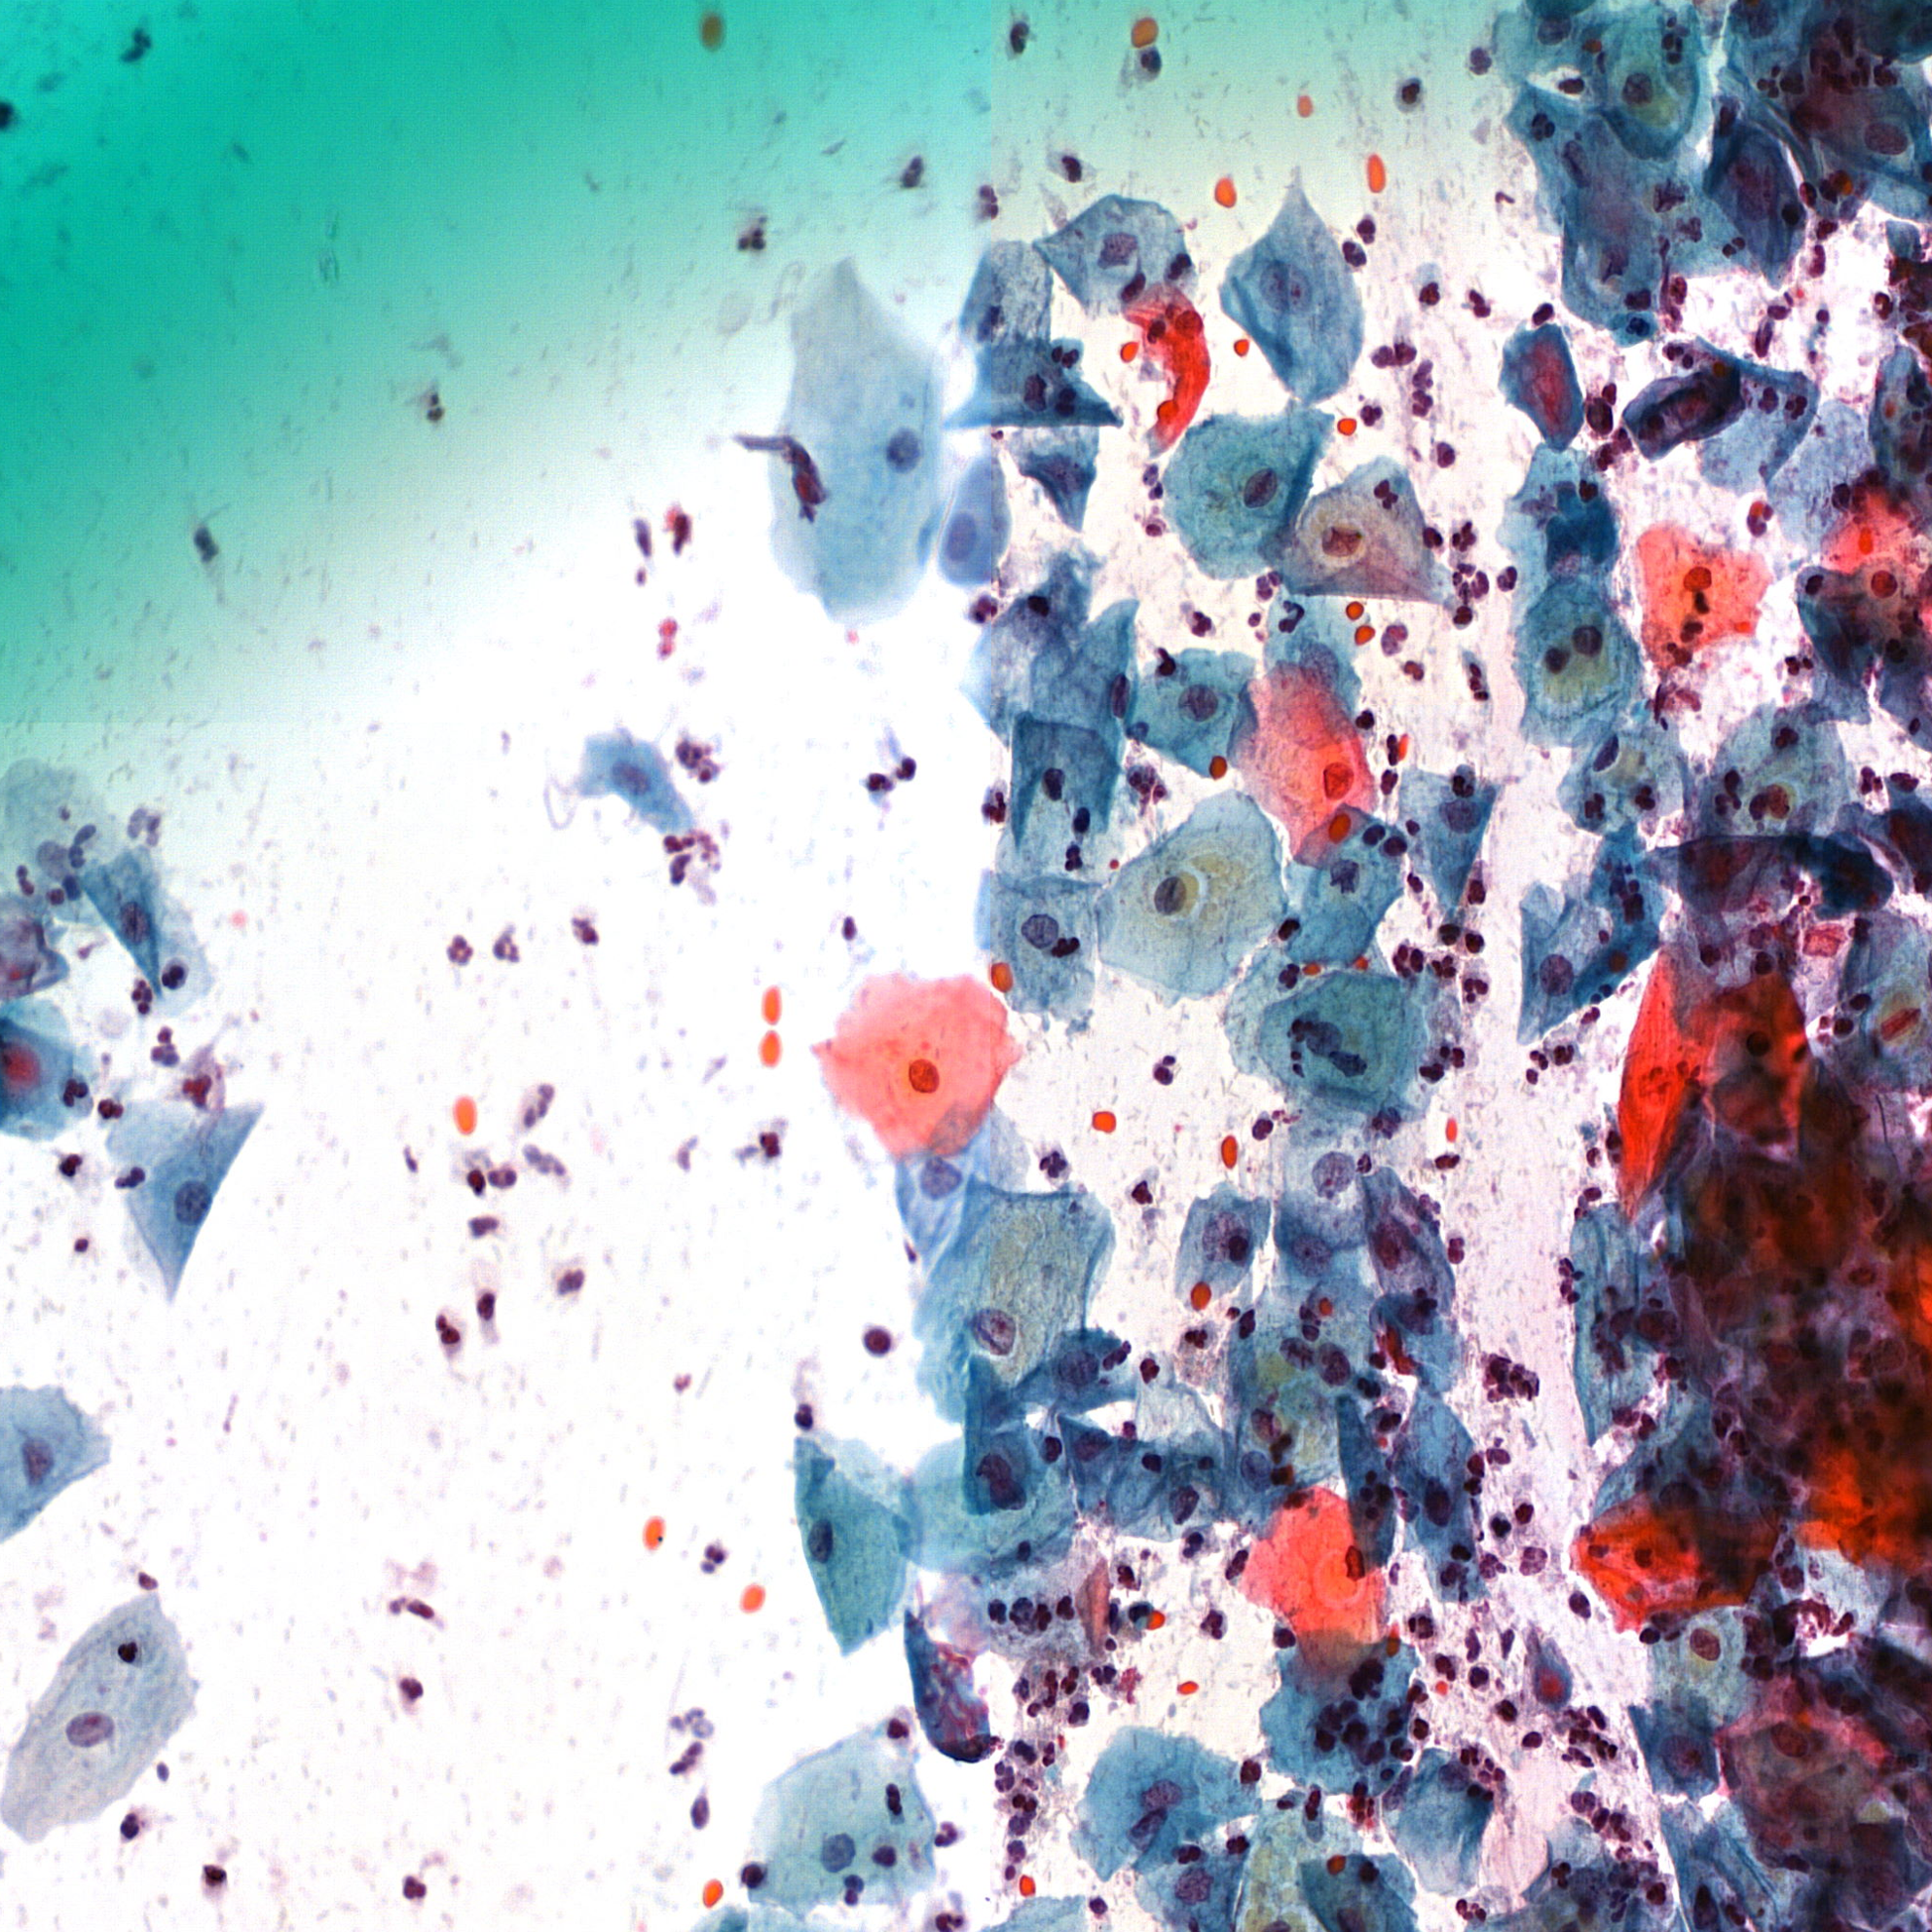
Conventional Pap smear, Papanicolaou stain, scanned with a 20x objective.
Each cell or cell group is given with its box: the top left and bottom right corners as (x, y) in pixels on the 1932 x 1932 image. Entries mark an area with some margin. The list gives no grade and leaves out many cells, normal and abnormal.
- (24, 991), (336, 1361): negative for intraepithelial lesion or malignancy (NILM)
- (0, 1294), (199, 1630): negative for intraepithelial lesion or malignancy (NILM)